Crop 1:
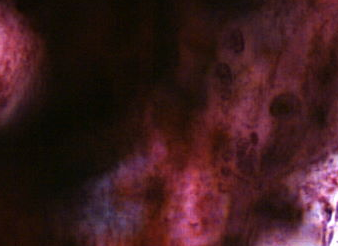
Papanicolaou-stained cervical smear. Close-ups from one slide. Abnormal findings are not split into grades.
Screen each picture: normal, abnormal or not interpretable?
Read as unsuitable for assessment.
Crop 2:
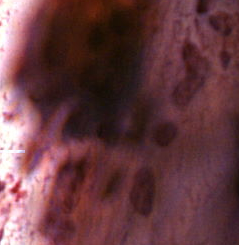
Seen here: unsuitable for assessment.